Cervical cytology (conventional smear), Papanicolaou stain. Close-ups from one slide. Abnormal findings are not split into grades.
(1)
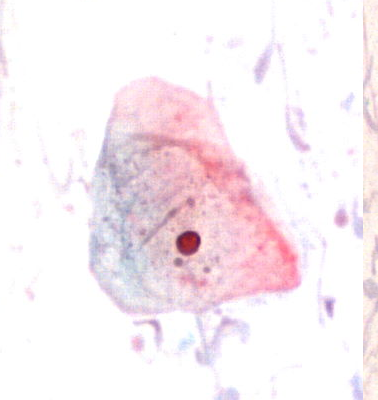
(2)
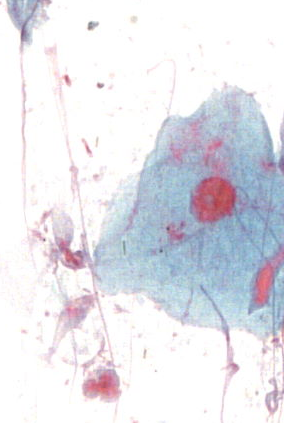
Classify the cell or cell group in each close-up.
Image 1: normal, NILM
Image 2: normal, NILM